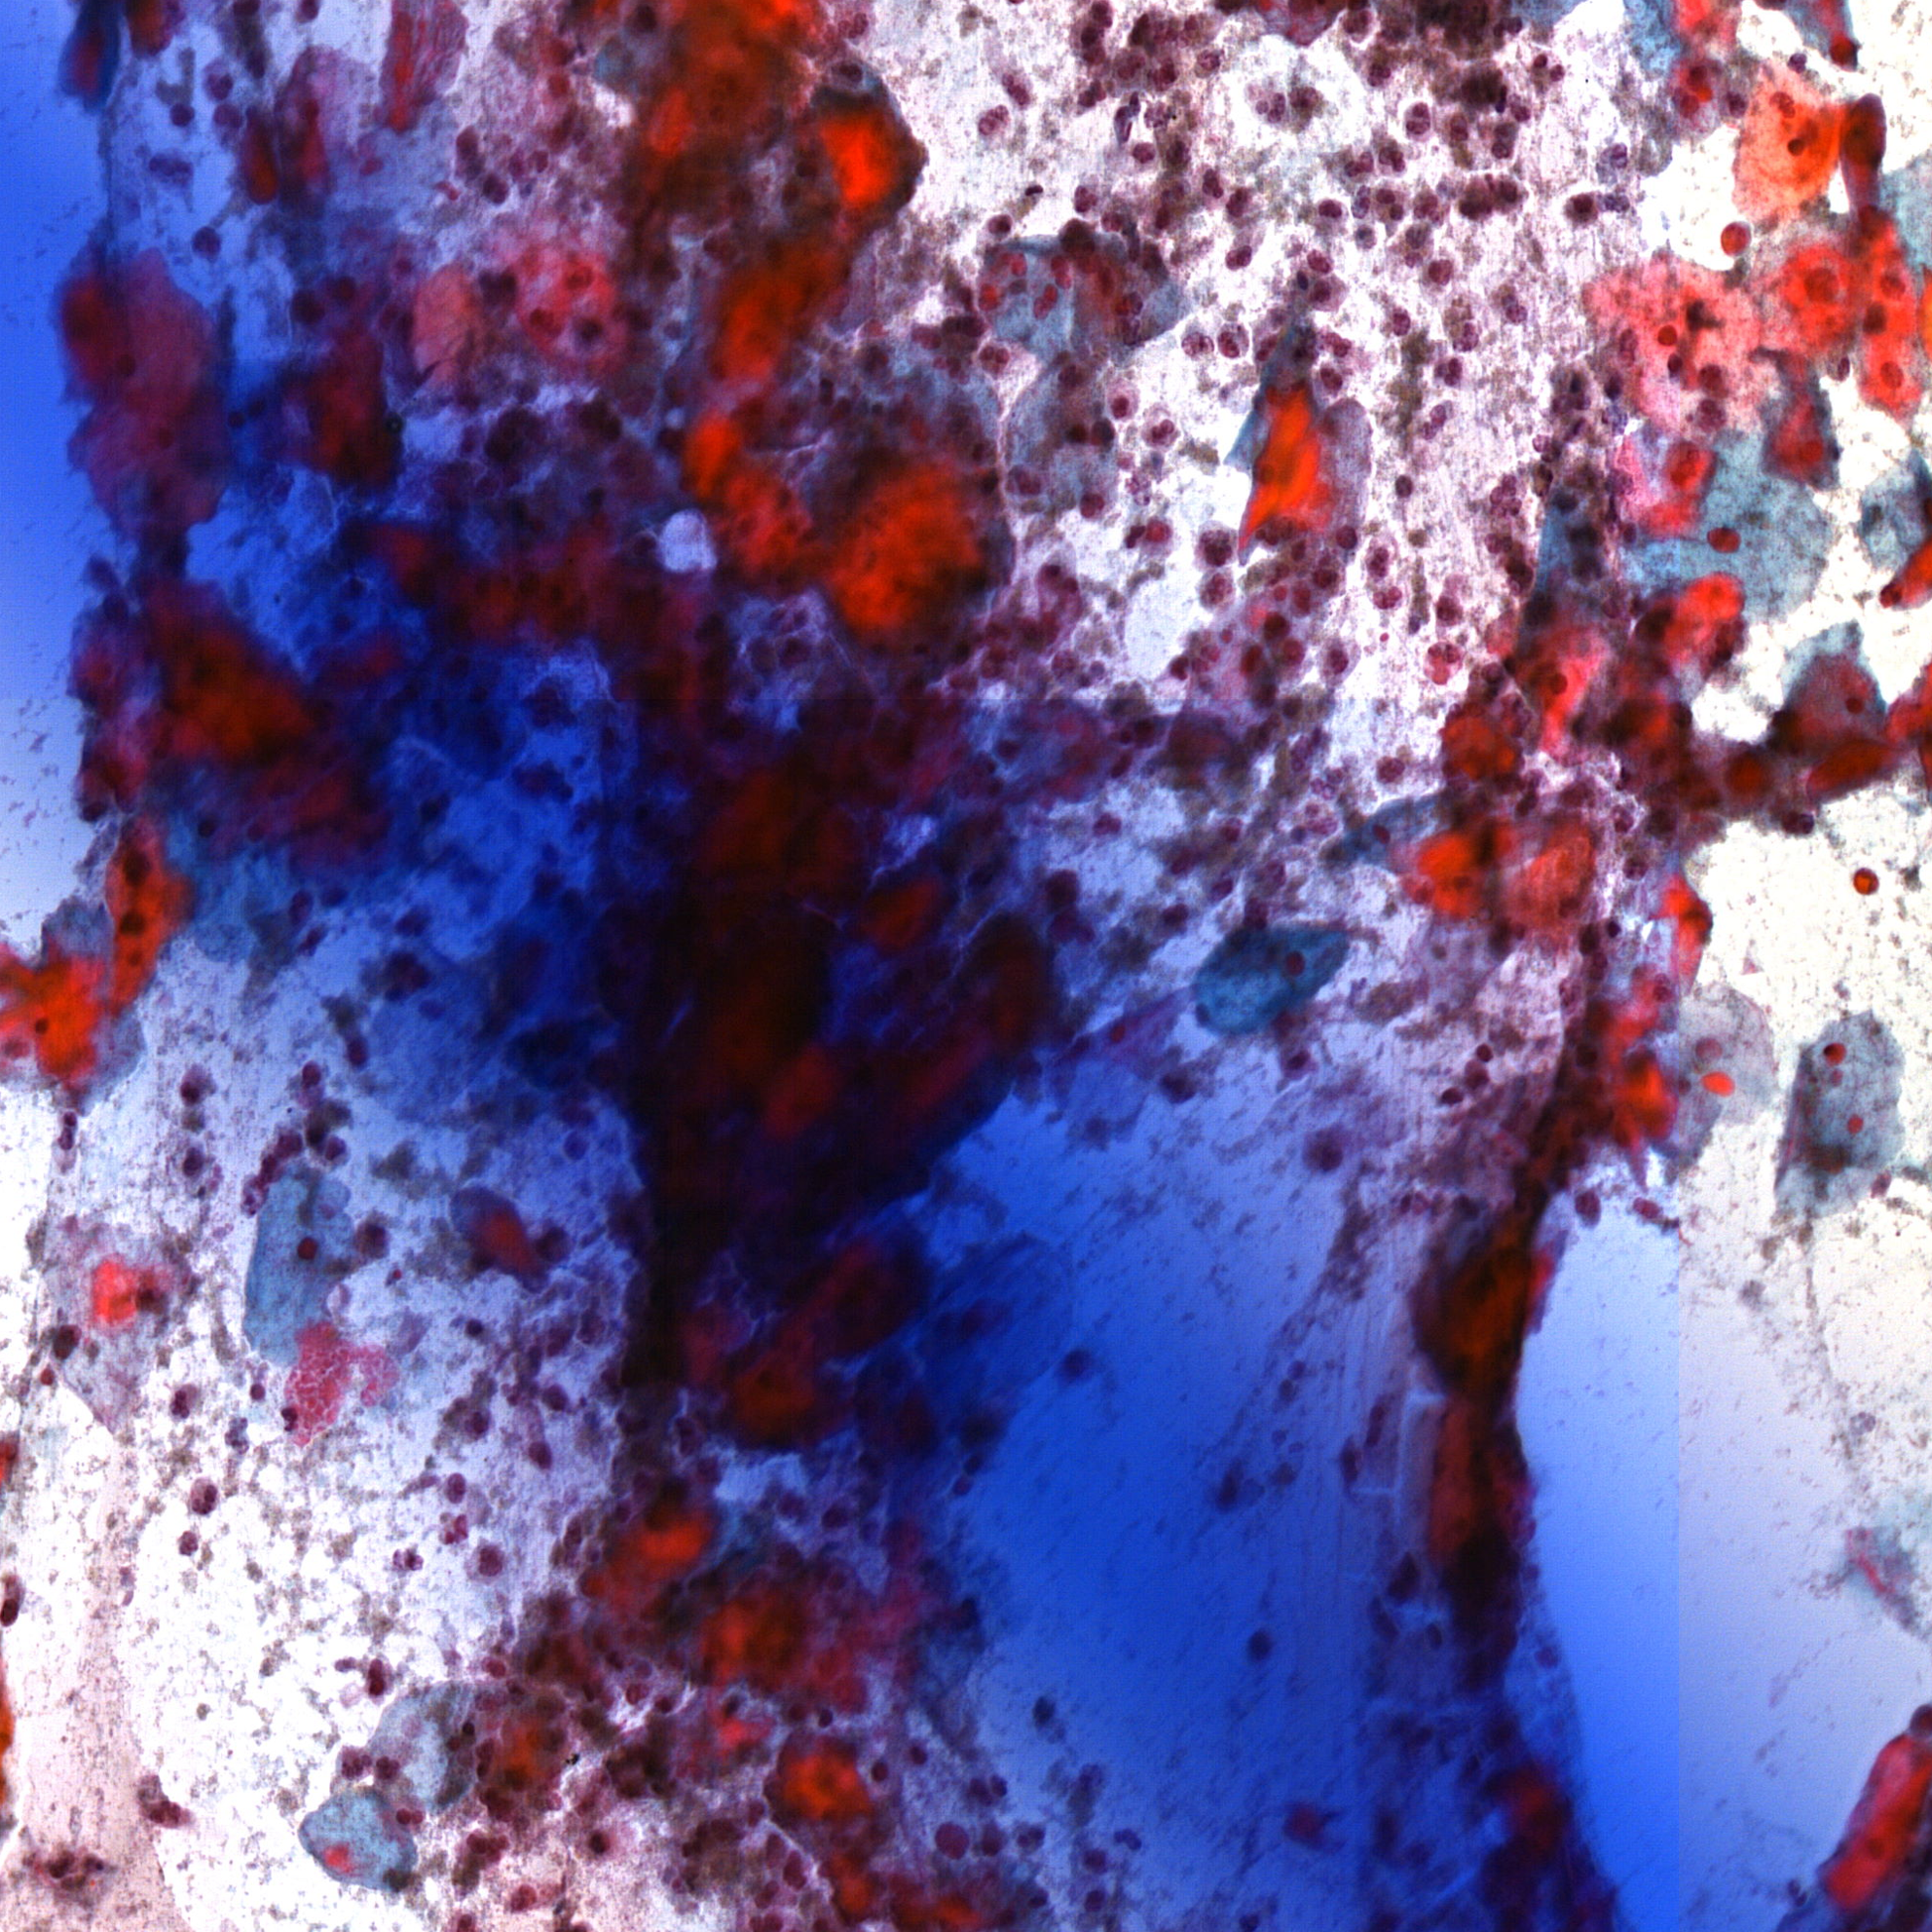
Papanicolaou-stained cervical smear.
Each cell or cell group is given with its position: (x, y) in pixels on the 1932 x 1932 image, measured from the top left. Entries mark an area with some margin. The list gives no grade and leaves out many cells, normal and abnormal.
Not interpretable at (47, 346)
Not interpretable at (1291, 451)
Normal cells (NILM) at (1750, 1045)
Normal cells (NILM) at (1851, 1119)
Normal cells (NILM) at (307, 1327)
Not interpretable at (807, 1780)
Not interpretable at (1713, 1857)